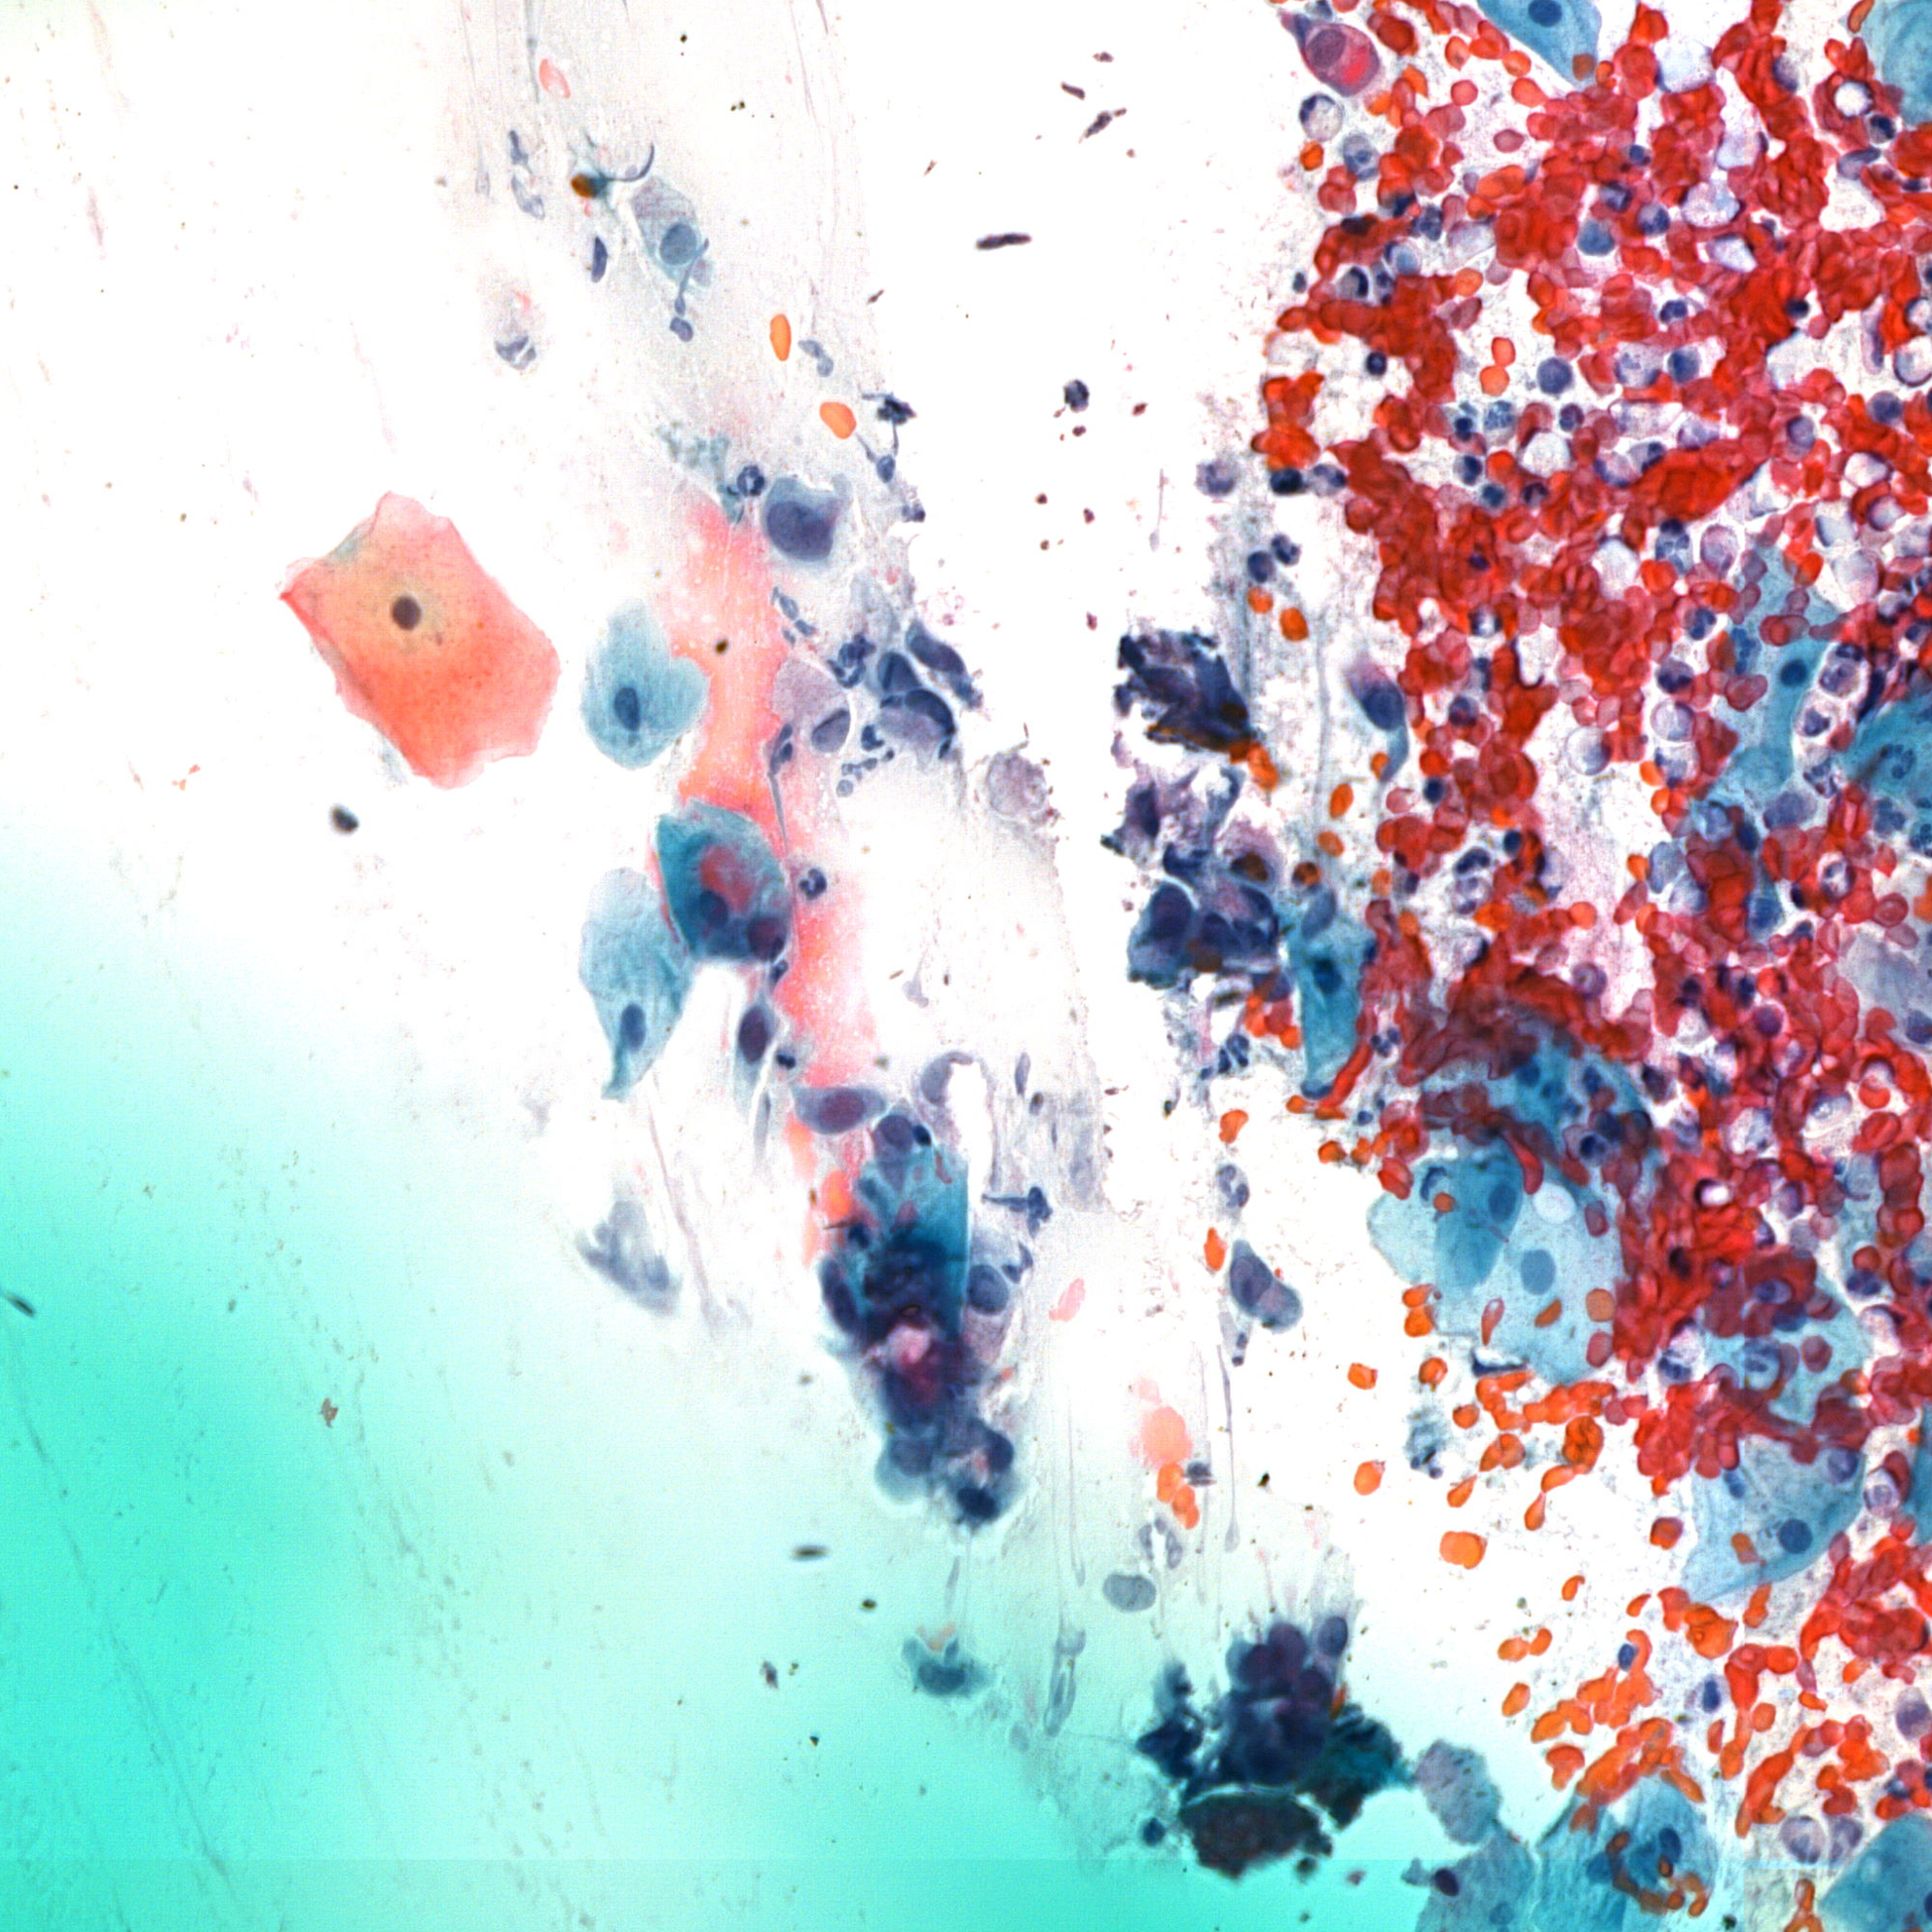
Conventional Pap smear, Papanicolaou stain, scanned with a 20x objective.
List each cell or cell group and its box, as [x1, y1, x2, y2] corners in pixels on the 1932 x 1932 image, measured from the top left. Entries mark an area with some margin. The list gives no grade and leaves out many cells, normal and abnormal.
1. No epithelial abnormality (NILM): [1270, 0, 1683, 137]